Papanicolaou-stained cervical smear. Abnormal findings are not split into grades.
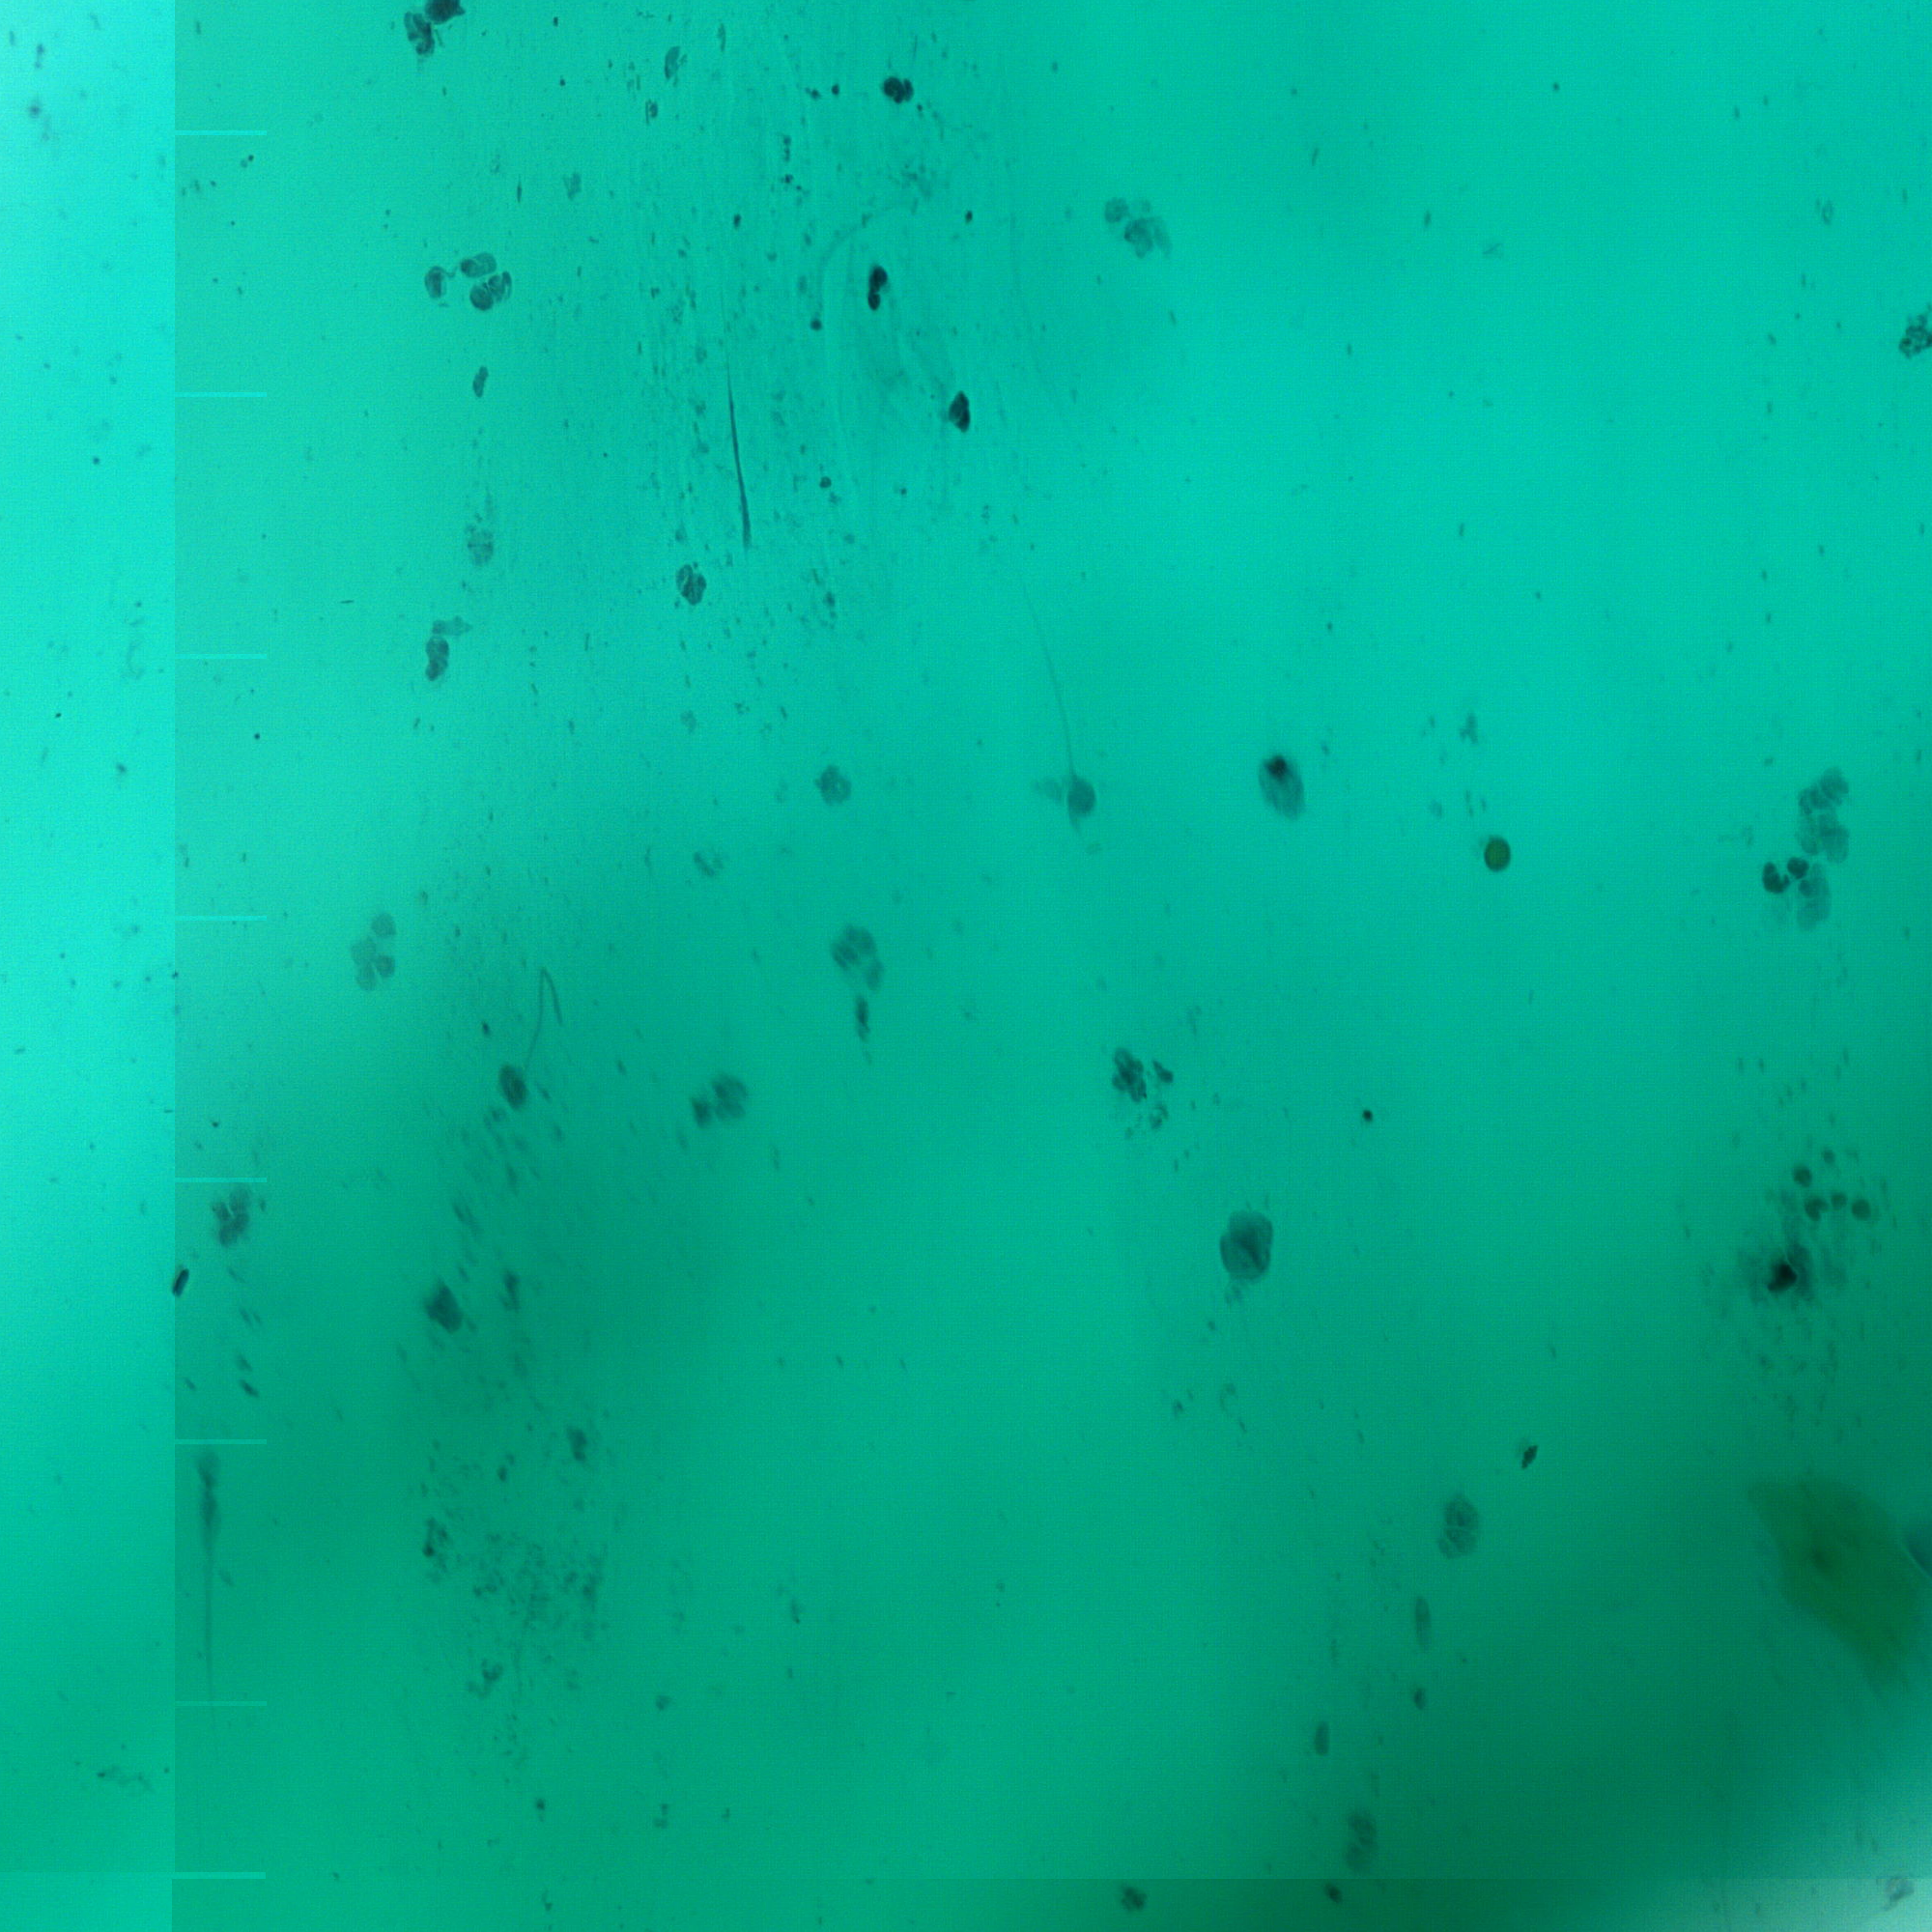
{"screening_result": "not interpretable"}